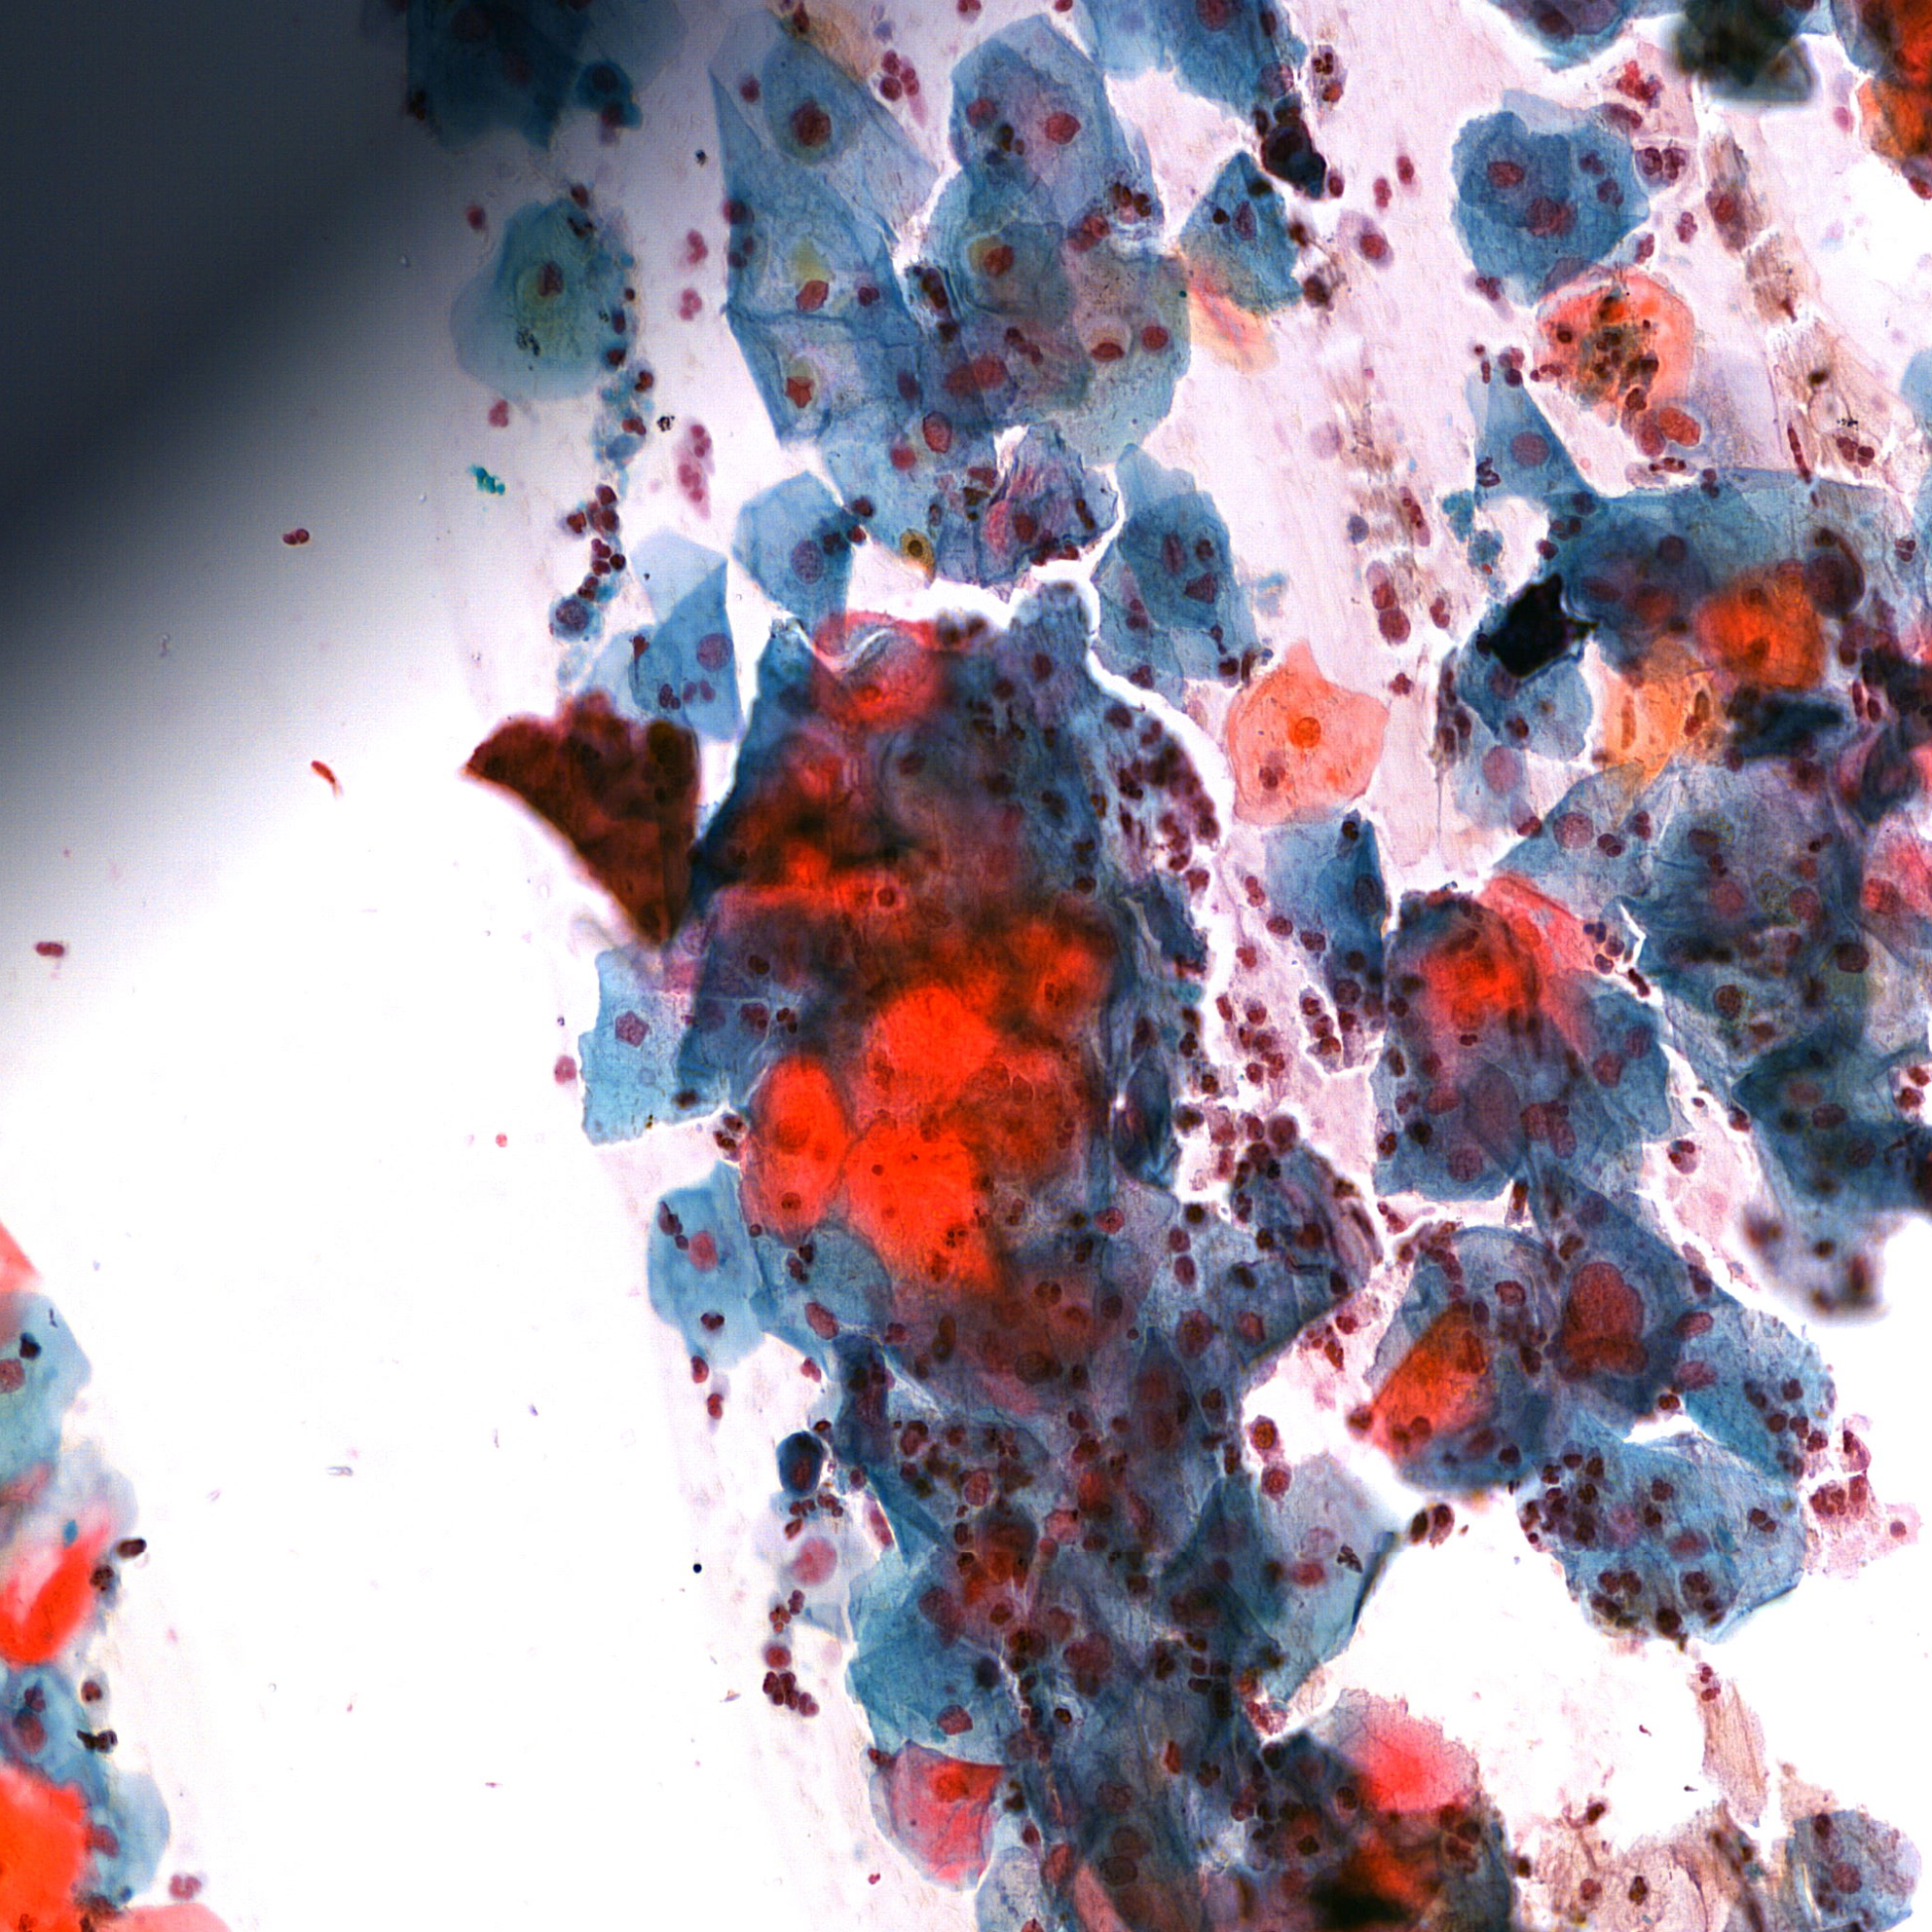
Digitized Pap smear, conventional preparation.
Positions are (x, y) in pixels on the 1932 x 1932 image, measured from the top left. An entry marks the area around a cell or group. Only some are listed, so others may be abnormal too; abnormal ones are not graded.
Epithelial cell abnormality: (1625, 354); (1534, 1353)
Negative for intraepithelial lesion or malignancy (NILM): (1555, 204); (1244, 229); (539, 310); (1430, 516); (1166, 582); (644, 1058); (1271, 1557)